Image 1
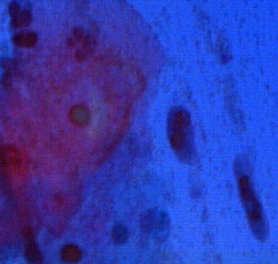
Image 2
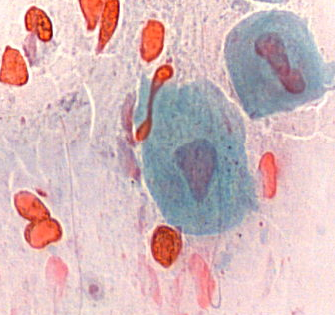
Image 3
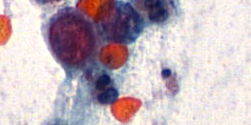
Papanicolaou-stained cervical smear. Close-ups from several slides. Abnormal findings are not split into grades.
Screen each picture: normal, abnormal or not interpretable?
Image 1: not interpretable
Image 2: abnormal epithelial cells
Image 3: abnormal epithelial cells